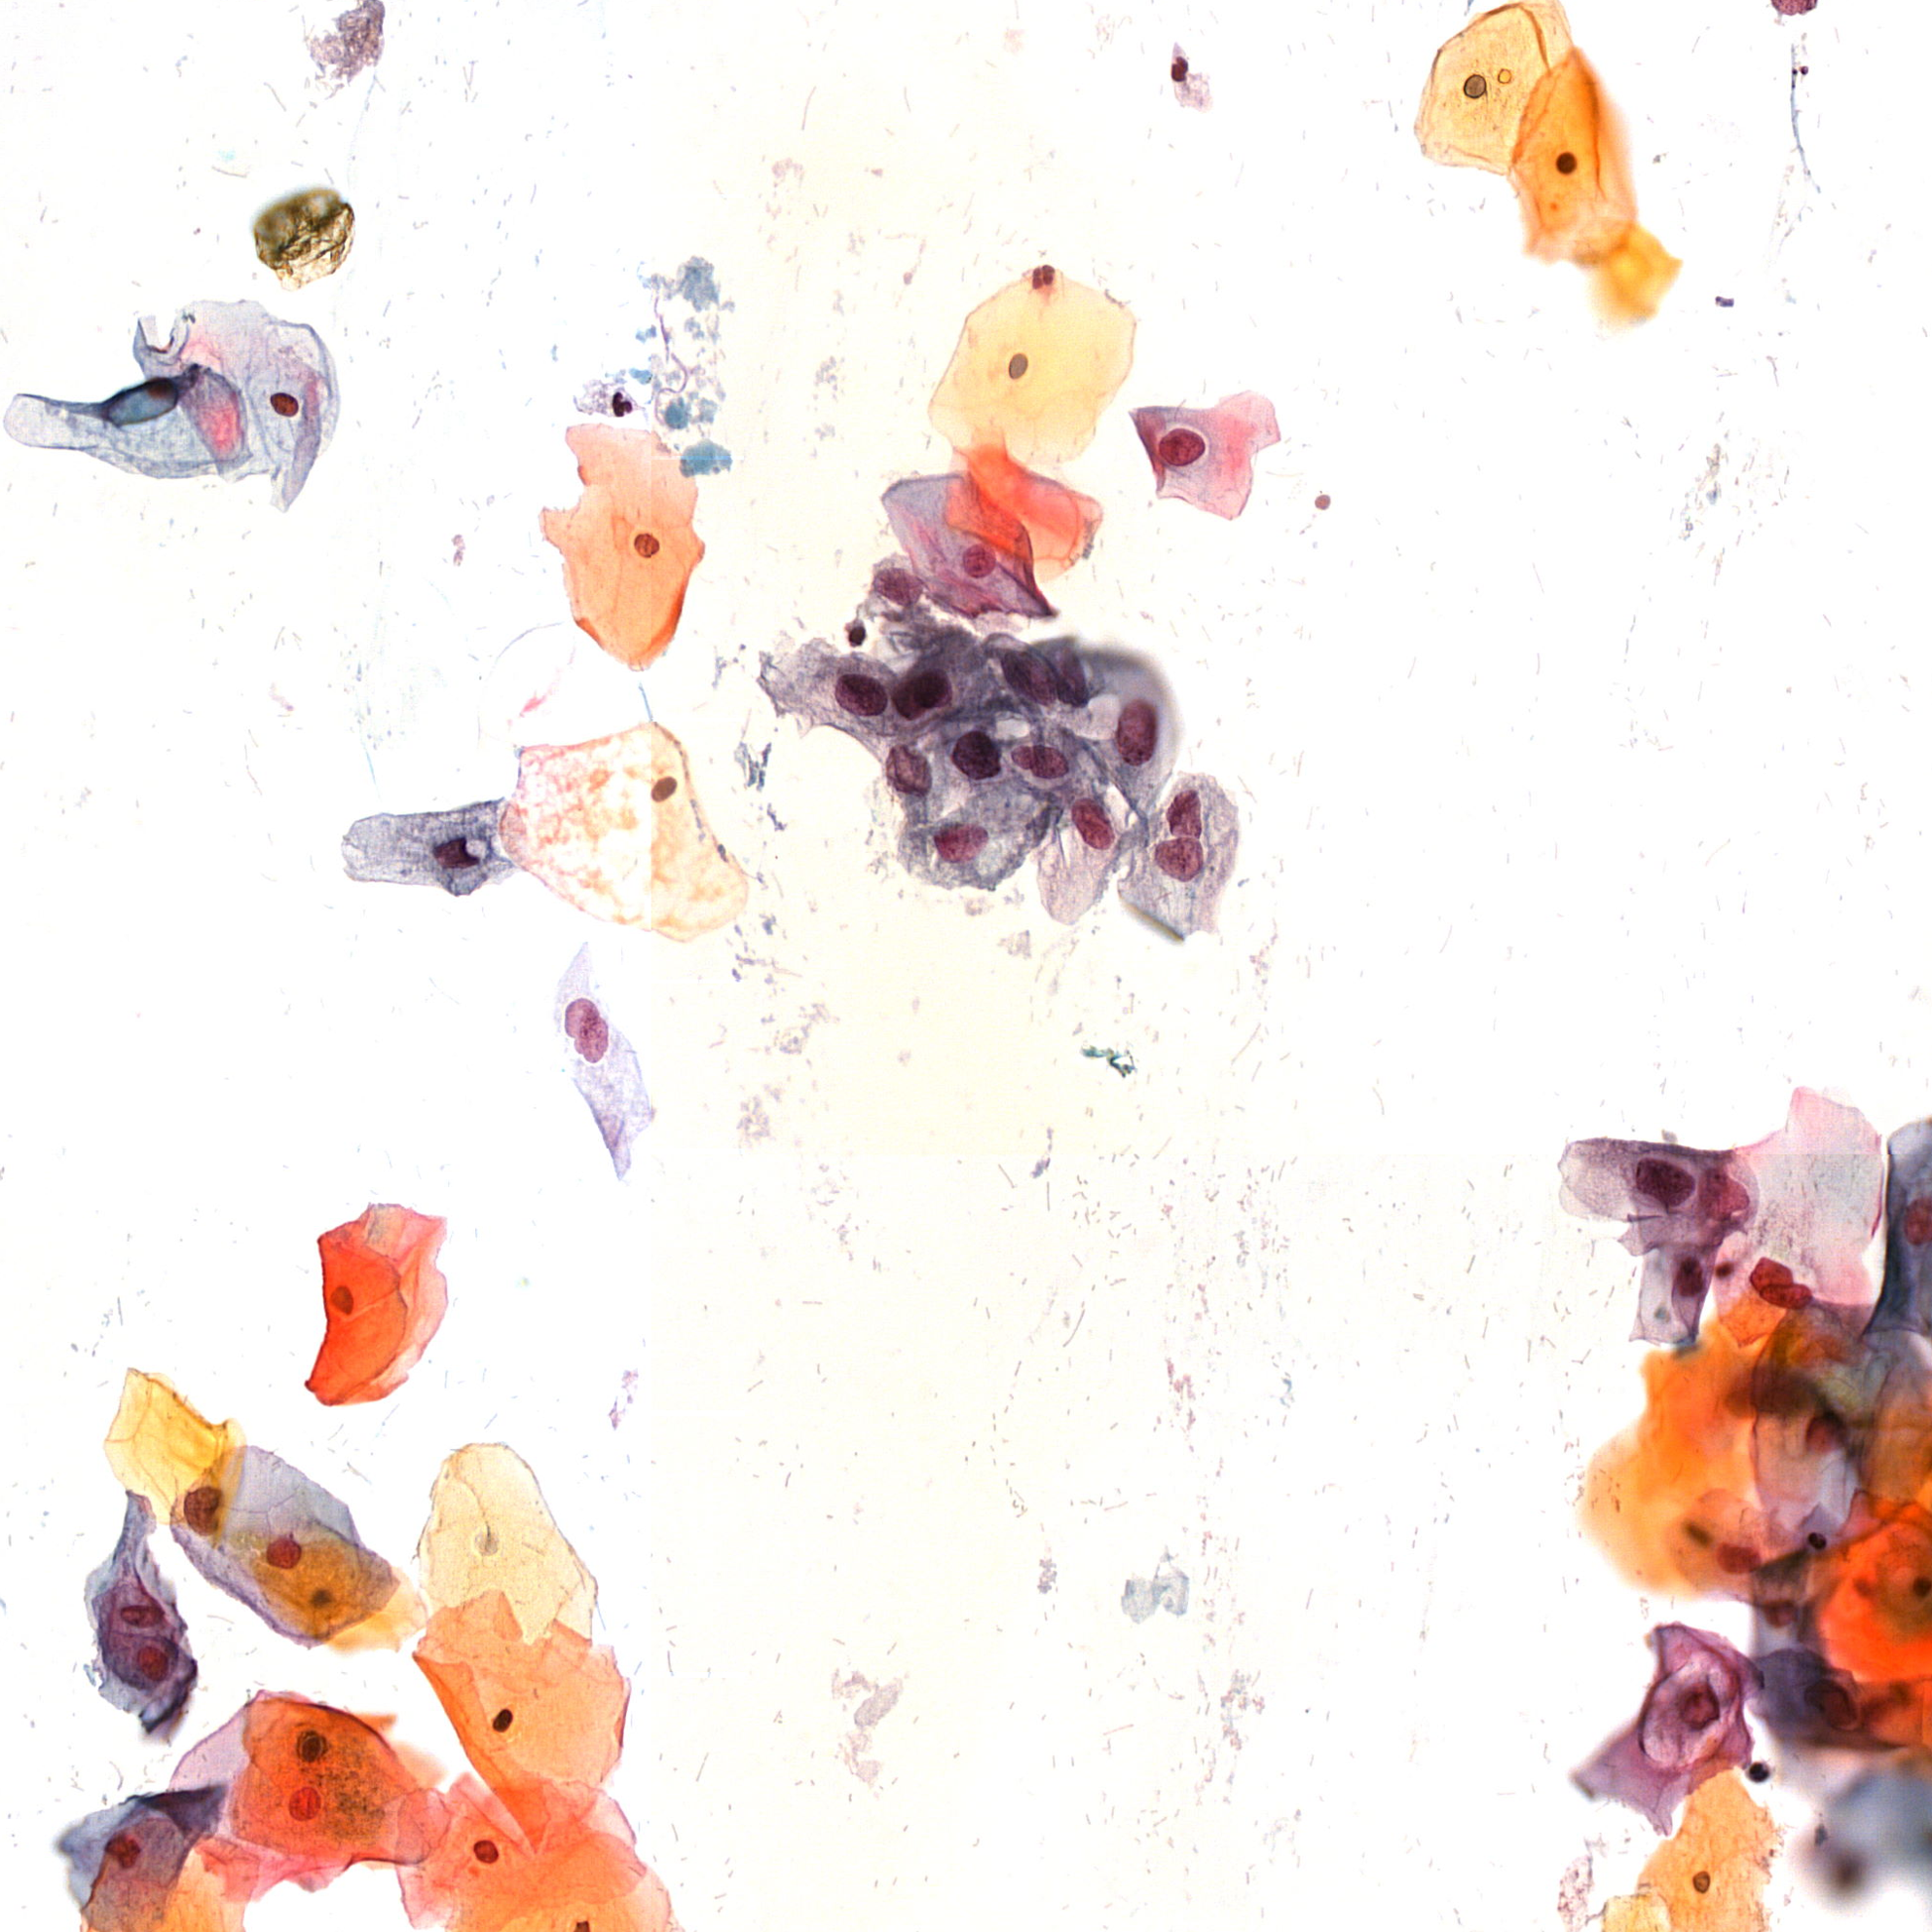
Digitized Pap smear, conventional preparation.
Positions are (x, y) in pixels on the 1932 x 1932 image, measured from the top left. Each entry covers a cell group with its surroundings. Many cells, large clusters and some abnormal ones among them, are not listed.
Normal cells (NILM) at (1197, 457)
Normal cells (NILM) at (441, 849)
Epithelial cell abnormality at (1671, 1224)
Normal cells (NILM) at (1667, 1721)
Normal cells (NILM) at (157, 1847)